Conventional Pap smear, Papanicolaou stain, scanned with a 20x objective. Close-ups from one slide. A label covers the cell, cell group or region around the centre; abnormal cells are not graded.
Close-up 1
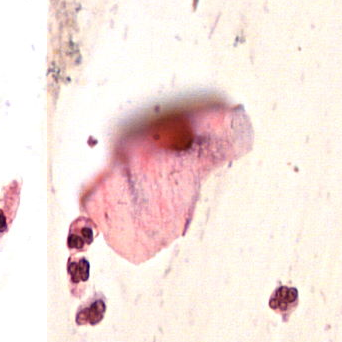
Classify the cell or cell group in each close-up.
Normal cells (NILM).
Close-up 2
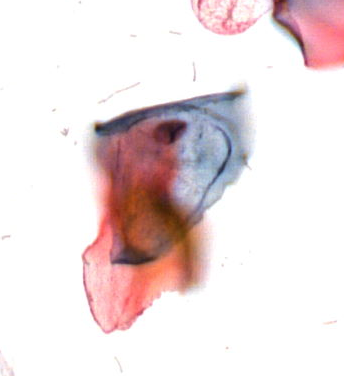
Interpretation: normal cells (NILM).
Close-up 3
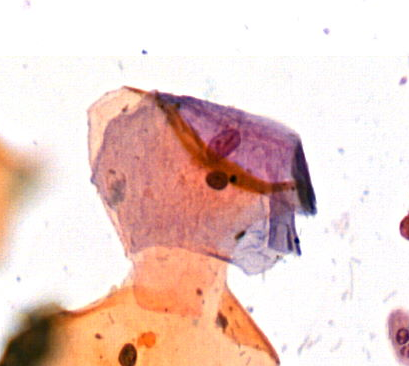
Normal cells (NILM).
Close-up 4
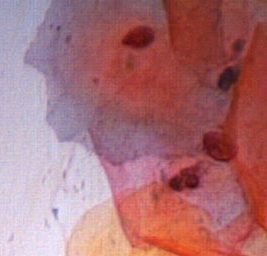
Seen here: normal cells (NILM).
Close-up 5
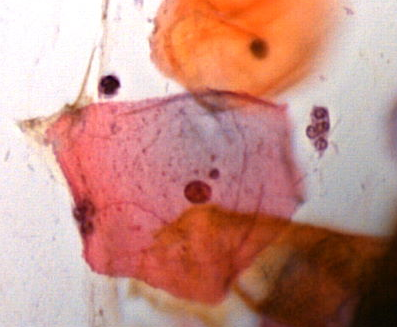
Read as normal cells (NILM).
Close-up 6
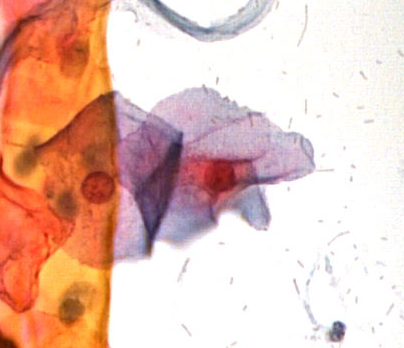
Normal cells (NILM).
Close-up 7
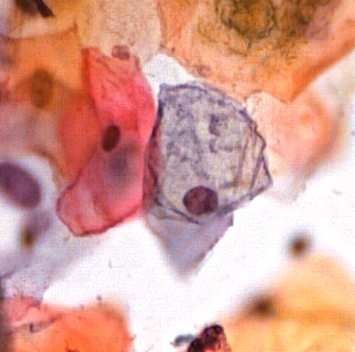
Classified as normal cells (NILM).
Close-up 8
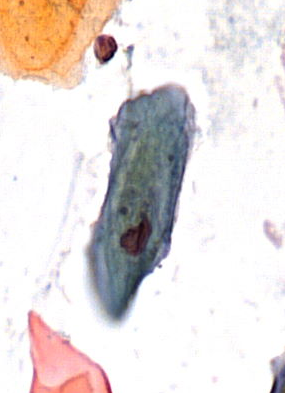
Read as normal cells (NILM).